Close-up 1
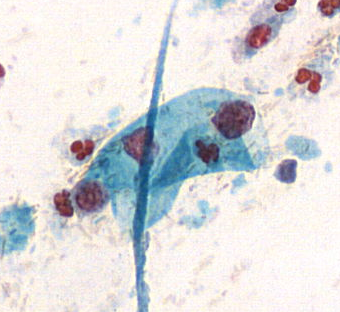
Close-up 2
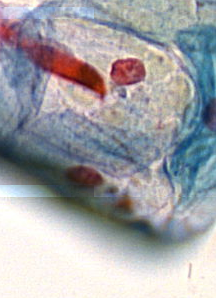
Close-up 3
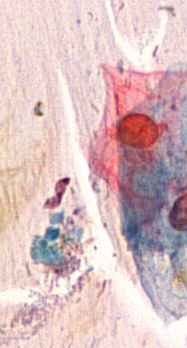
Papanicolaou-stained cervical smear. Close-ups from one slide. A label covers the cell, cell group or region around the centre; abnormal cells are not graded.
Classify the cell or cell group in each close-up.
Close-up 1: epithelial cell abnormality
Close-up 2: normal, NILM
Close-up 3: normal, NILM